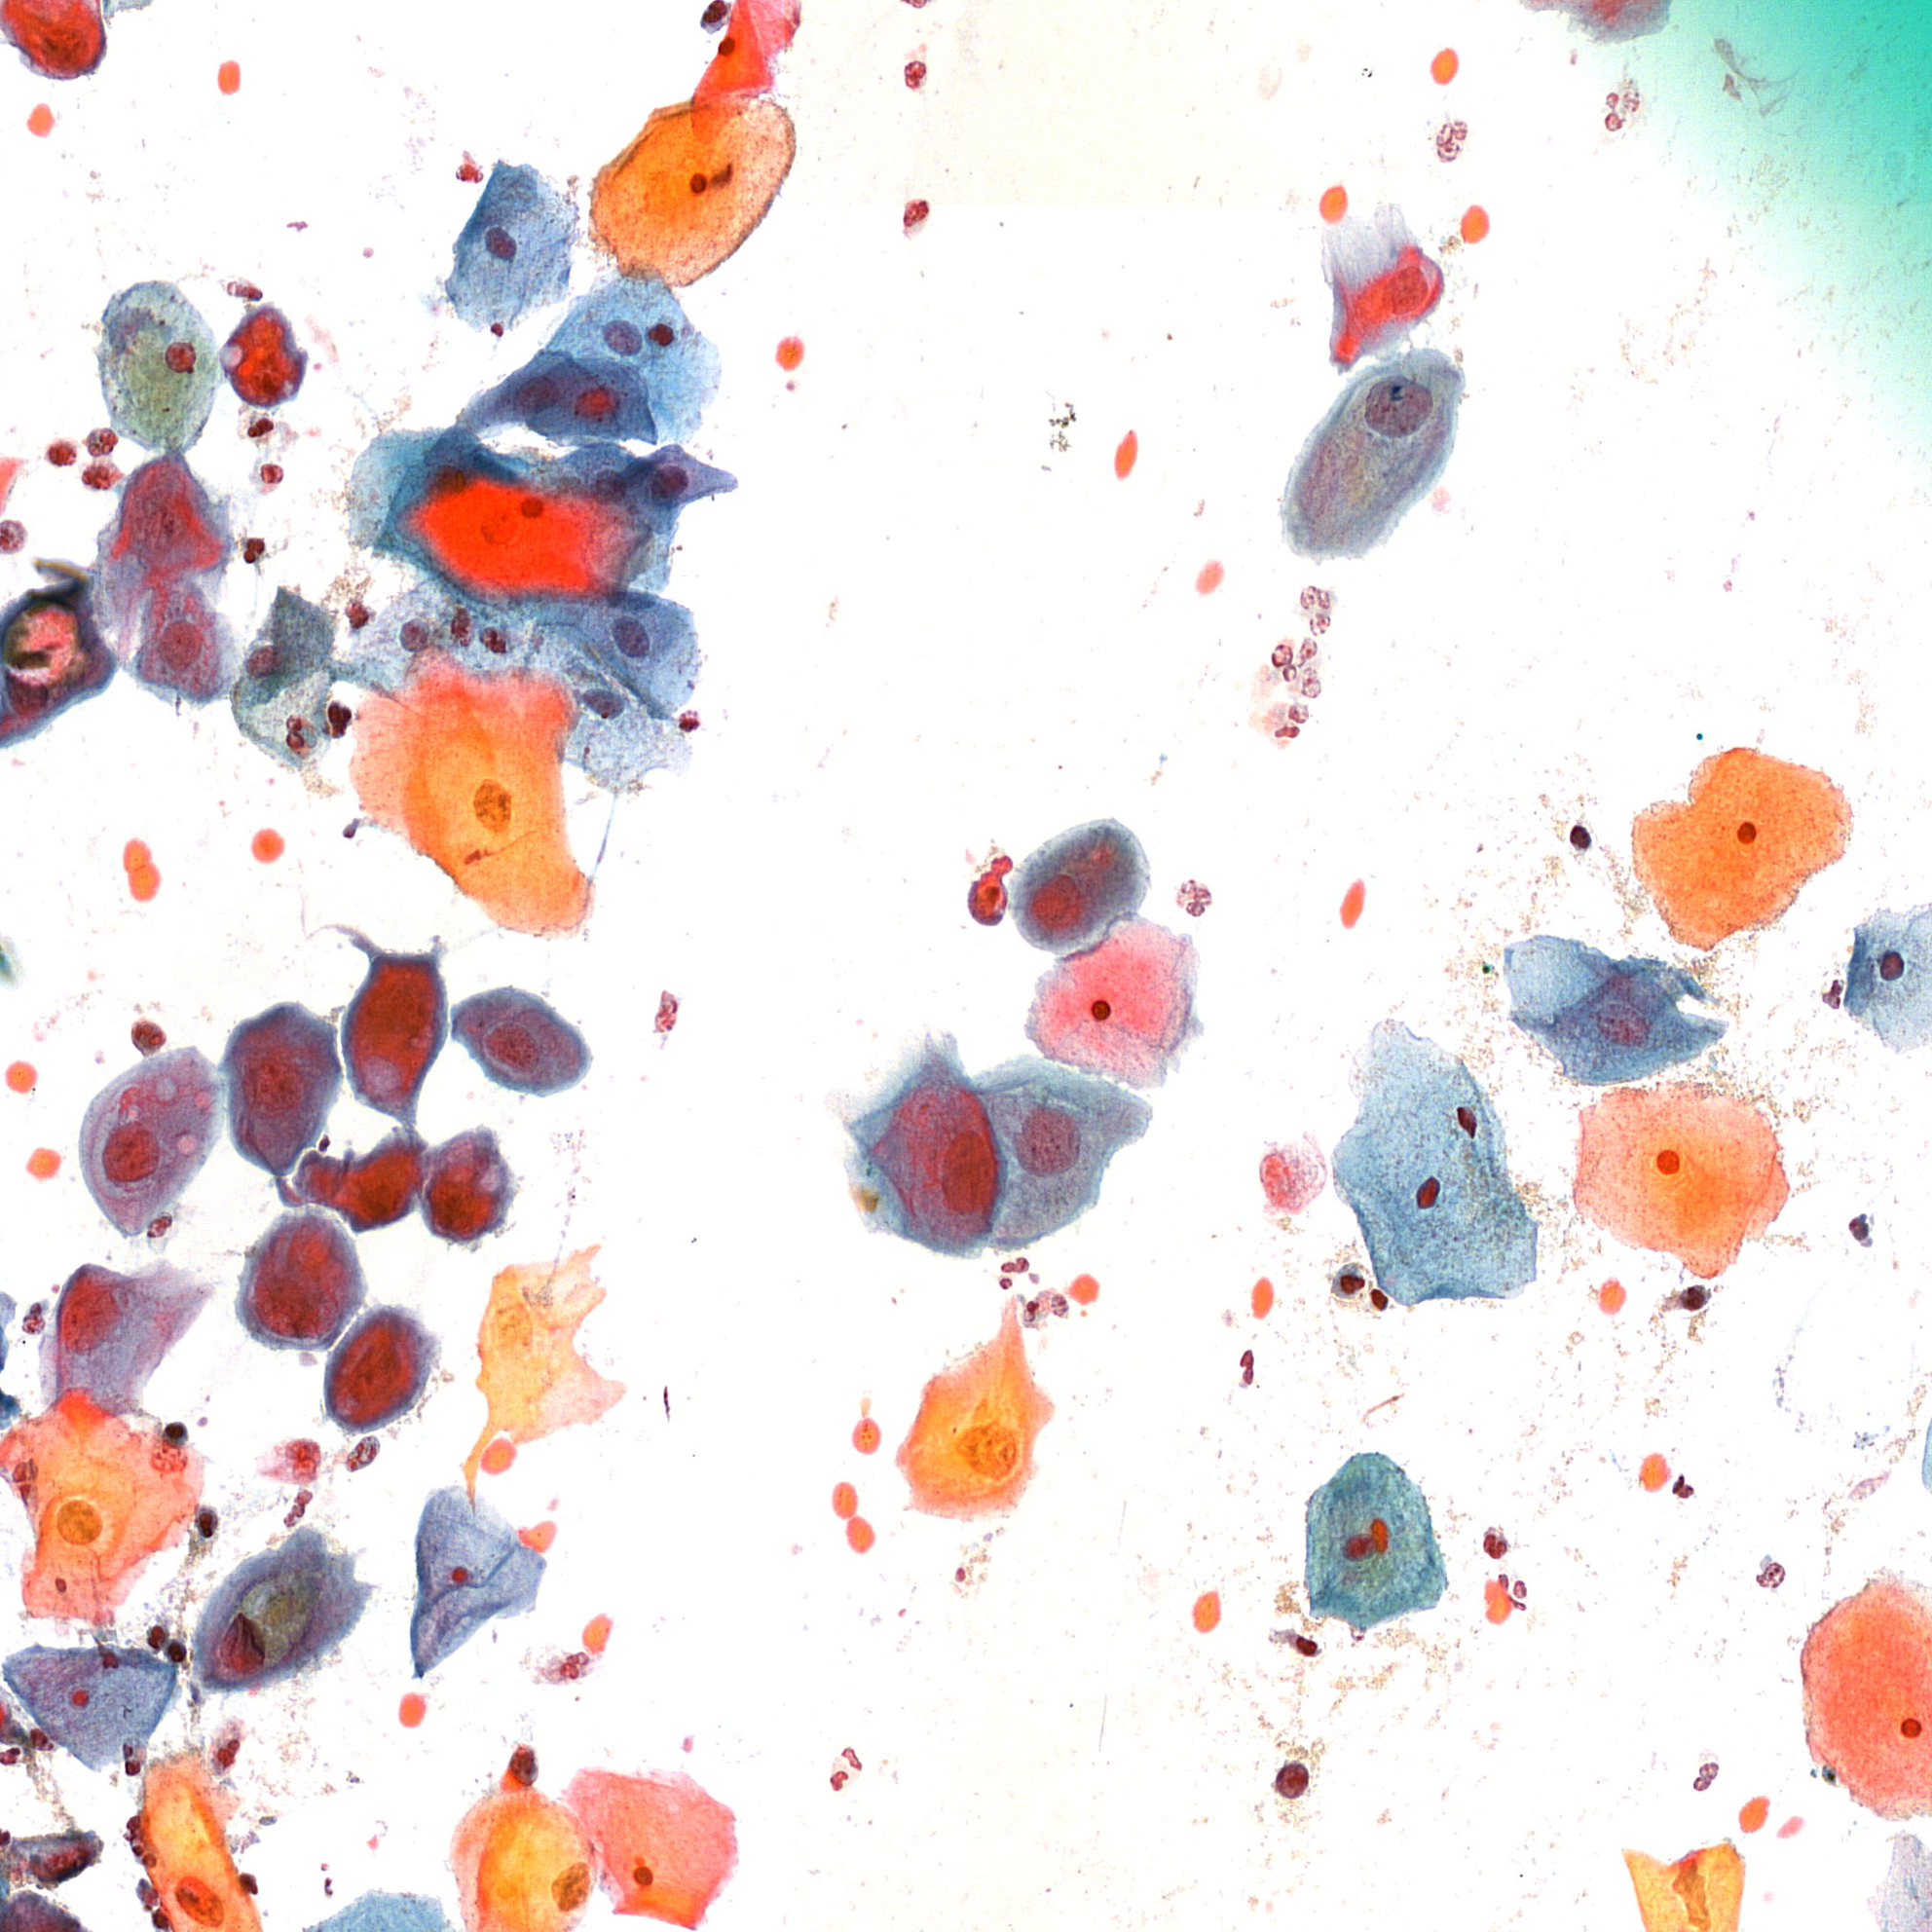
Papanicolaou-stained cervical smear.
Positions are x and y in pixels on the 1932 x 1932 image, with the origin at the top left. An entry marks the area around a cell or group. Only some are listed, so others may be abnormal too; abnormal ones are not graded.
Abnormal cells (epithelial cell abnormality): x=625, y=356; x=1368, y=457; x=1101, y=951; x=966, y=1165; x=96, y=1320; x=539, y=1343; x=973, y=1430; x=139, y=1505; x=276, y=1625
Normal, NILM: x=510, y=242; x=1738, y=843; x=1440, y=1177; x=1374, y=1539; x=471, y=1582; x=1869, y=1711